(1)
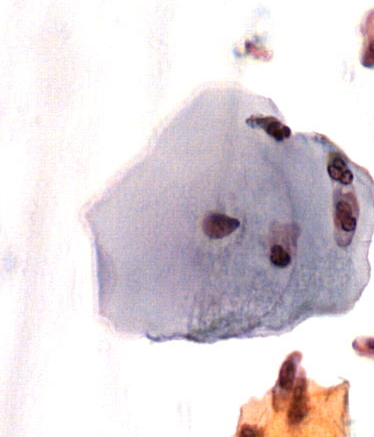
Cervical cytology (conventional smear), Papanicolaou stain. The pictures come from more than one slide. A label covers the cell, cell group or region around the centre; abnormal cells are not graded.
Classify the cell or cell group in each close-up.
Read as normal, NILM.
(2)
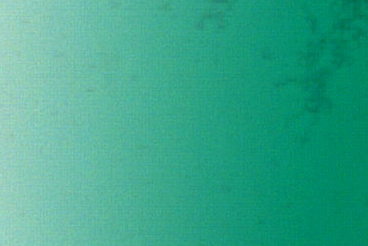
Classified as not interpretable.
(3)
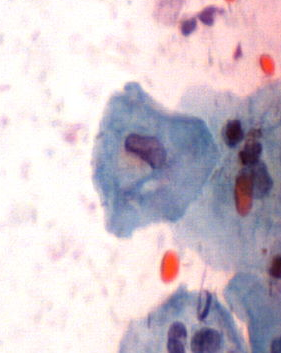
Classified as normal, NILM.
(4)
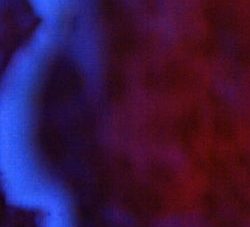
Interpretation: not interpretable.
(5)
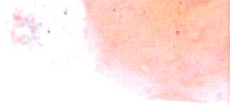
Not interpretable.